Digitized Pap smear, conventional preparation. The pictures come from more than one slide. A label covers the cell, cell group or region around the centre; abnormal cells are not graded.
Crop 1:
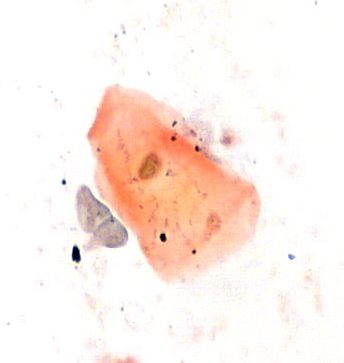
Seen here: normal cells (NILM).
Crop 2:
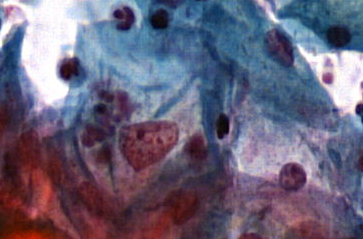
Classified as abnormal cells (epithelial cell abnormality).
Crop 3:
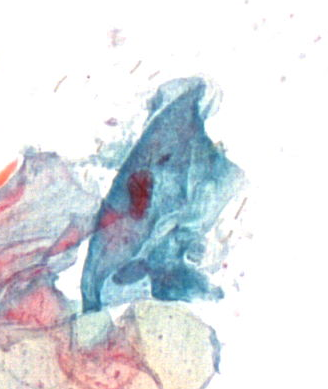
Read as abnormal cells (epithelial cell abnormality).
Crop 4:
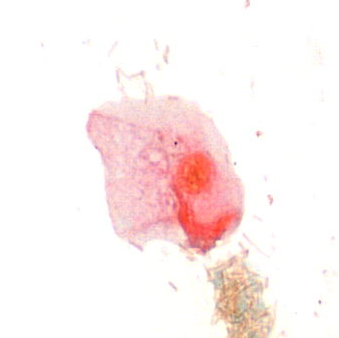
Read as unsuitable for assessment.
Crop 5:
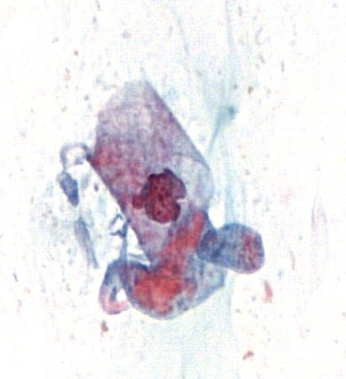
Interpretation: abnormal cells (epithelial cell abnormality).